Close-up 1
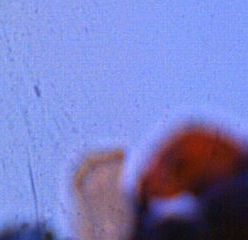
Conventional Pap smear, Papanicolaou stain, scanned with a 20x objective.
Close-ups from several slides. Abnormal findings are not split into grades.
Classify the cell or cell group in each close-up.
Interpretation: not suitable for evaluation.
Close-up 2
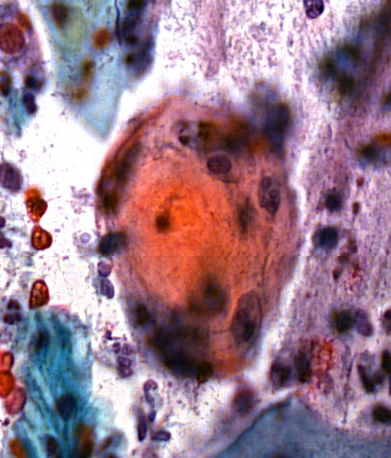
Interpretation: normal, NILM.
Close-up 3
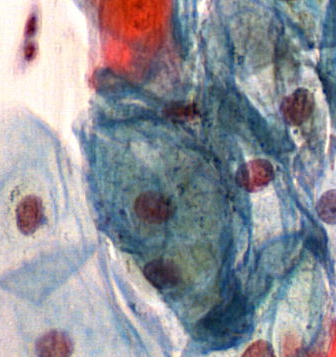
Classified as normal, NILM.
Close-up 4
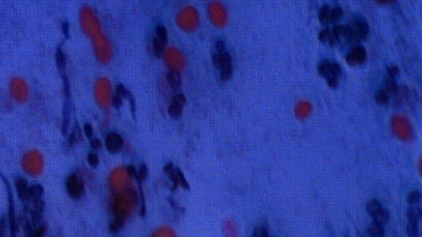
Interpretation: not suitable for evaluation.
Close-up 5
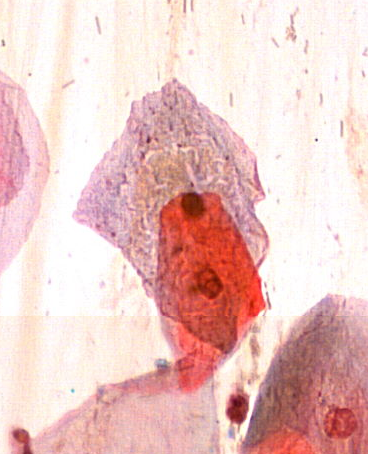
Classified as normal, NILM.
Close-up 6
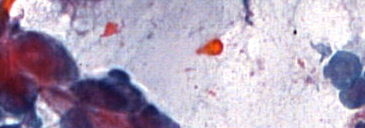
Seen here: abnormal cells (epithelial cell abnormality).